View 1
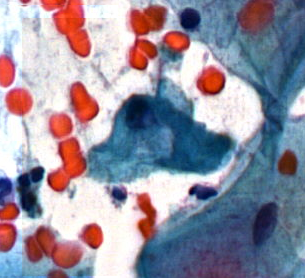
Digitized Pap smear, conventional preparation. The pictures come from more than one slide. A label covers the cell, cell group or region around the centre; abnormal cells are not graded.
Interpretation: epithelial cell abnormality.
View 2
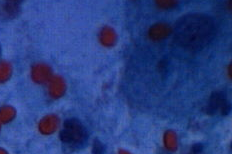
Not suitable for evaluation.
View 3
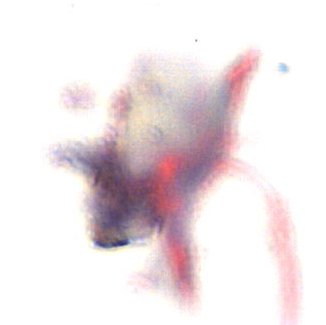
Interpretation: not suitable for evaluation.
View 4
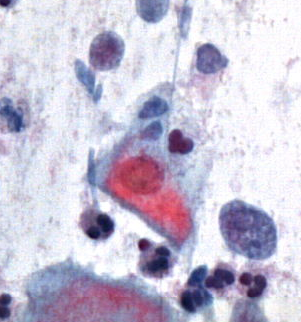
Seen here: normal, NILM.
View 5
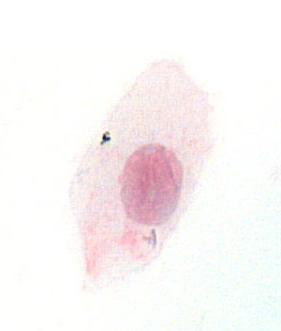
Classified as not suitable for evaluation.
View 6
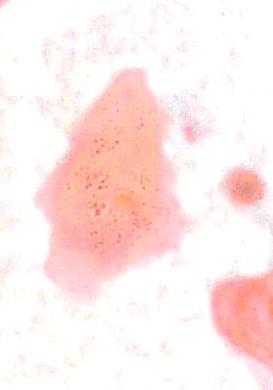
Seen here: not suitable for evaluation.